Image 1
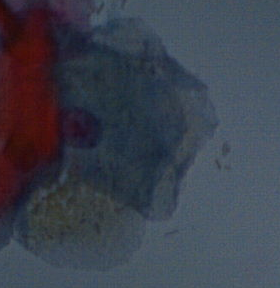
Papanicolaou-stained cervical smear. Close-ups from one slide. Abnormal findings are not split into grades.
Screening result: unsuitable for assessment
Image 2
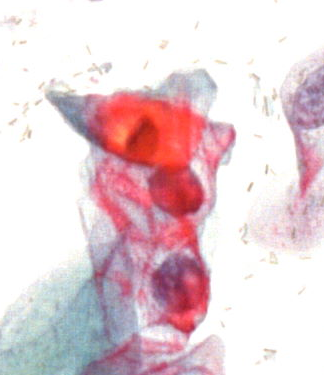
Screening result: abnormal epithelial cells
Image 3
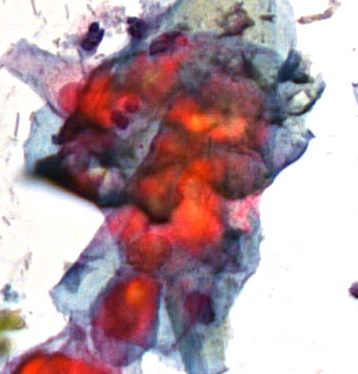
Screening result: unsuitable for assessment
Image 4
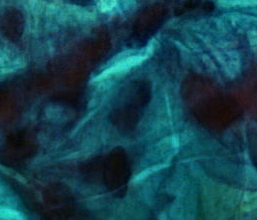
Screening result: unsuitable for assessment
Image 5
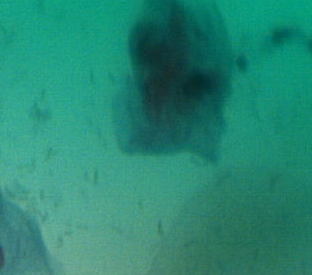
Screening result: unsuitable for assessment